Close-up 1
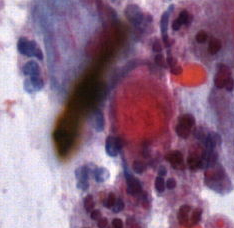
Conventional Pap smear, Papanicolaou stain, scanned with a 20x objective.
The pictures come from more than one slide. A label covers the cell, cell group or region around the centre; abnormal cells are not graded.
Unsuitable for assessment.
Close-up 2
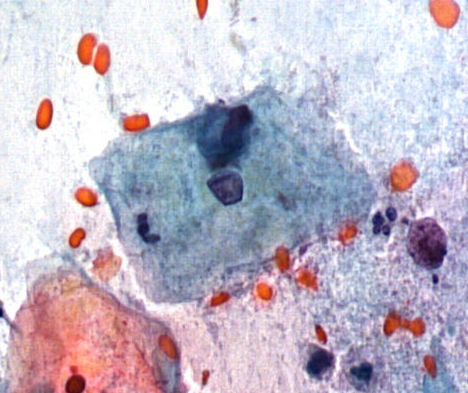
Seen here: no epithelial abnormality (NILM).
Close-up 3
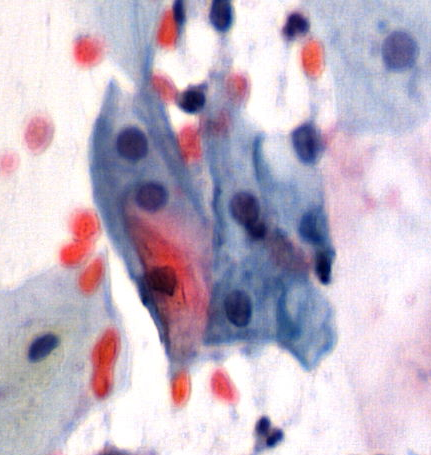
Read as no epithelial abnormality (NILM).